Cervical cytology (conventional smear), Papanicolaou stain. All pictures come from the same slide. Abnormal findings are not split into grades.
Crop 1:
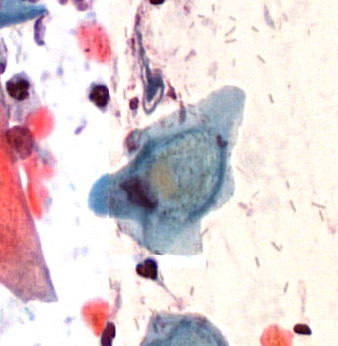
Classified as no epithelial abnormality (NILM).
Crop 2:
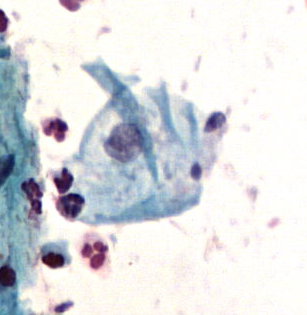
No epithelial abnormality (NILM).
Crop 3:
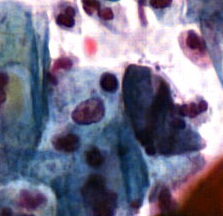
Seen here: abnormal cells (epithelial cell abnormality).
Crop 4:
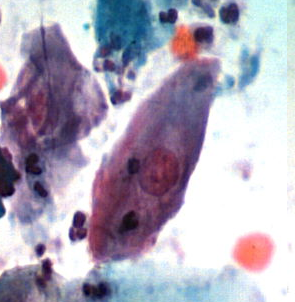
Seen here: no epithelial abnormality (NILM).
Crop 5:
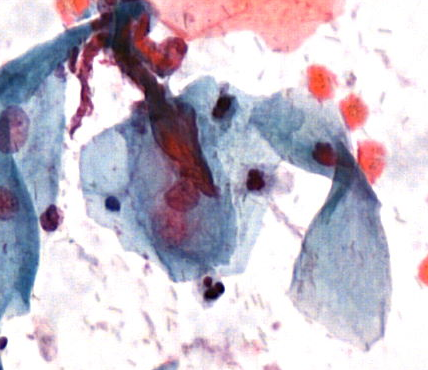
Interpretation: no epithelial abnormality (NILM).